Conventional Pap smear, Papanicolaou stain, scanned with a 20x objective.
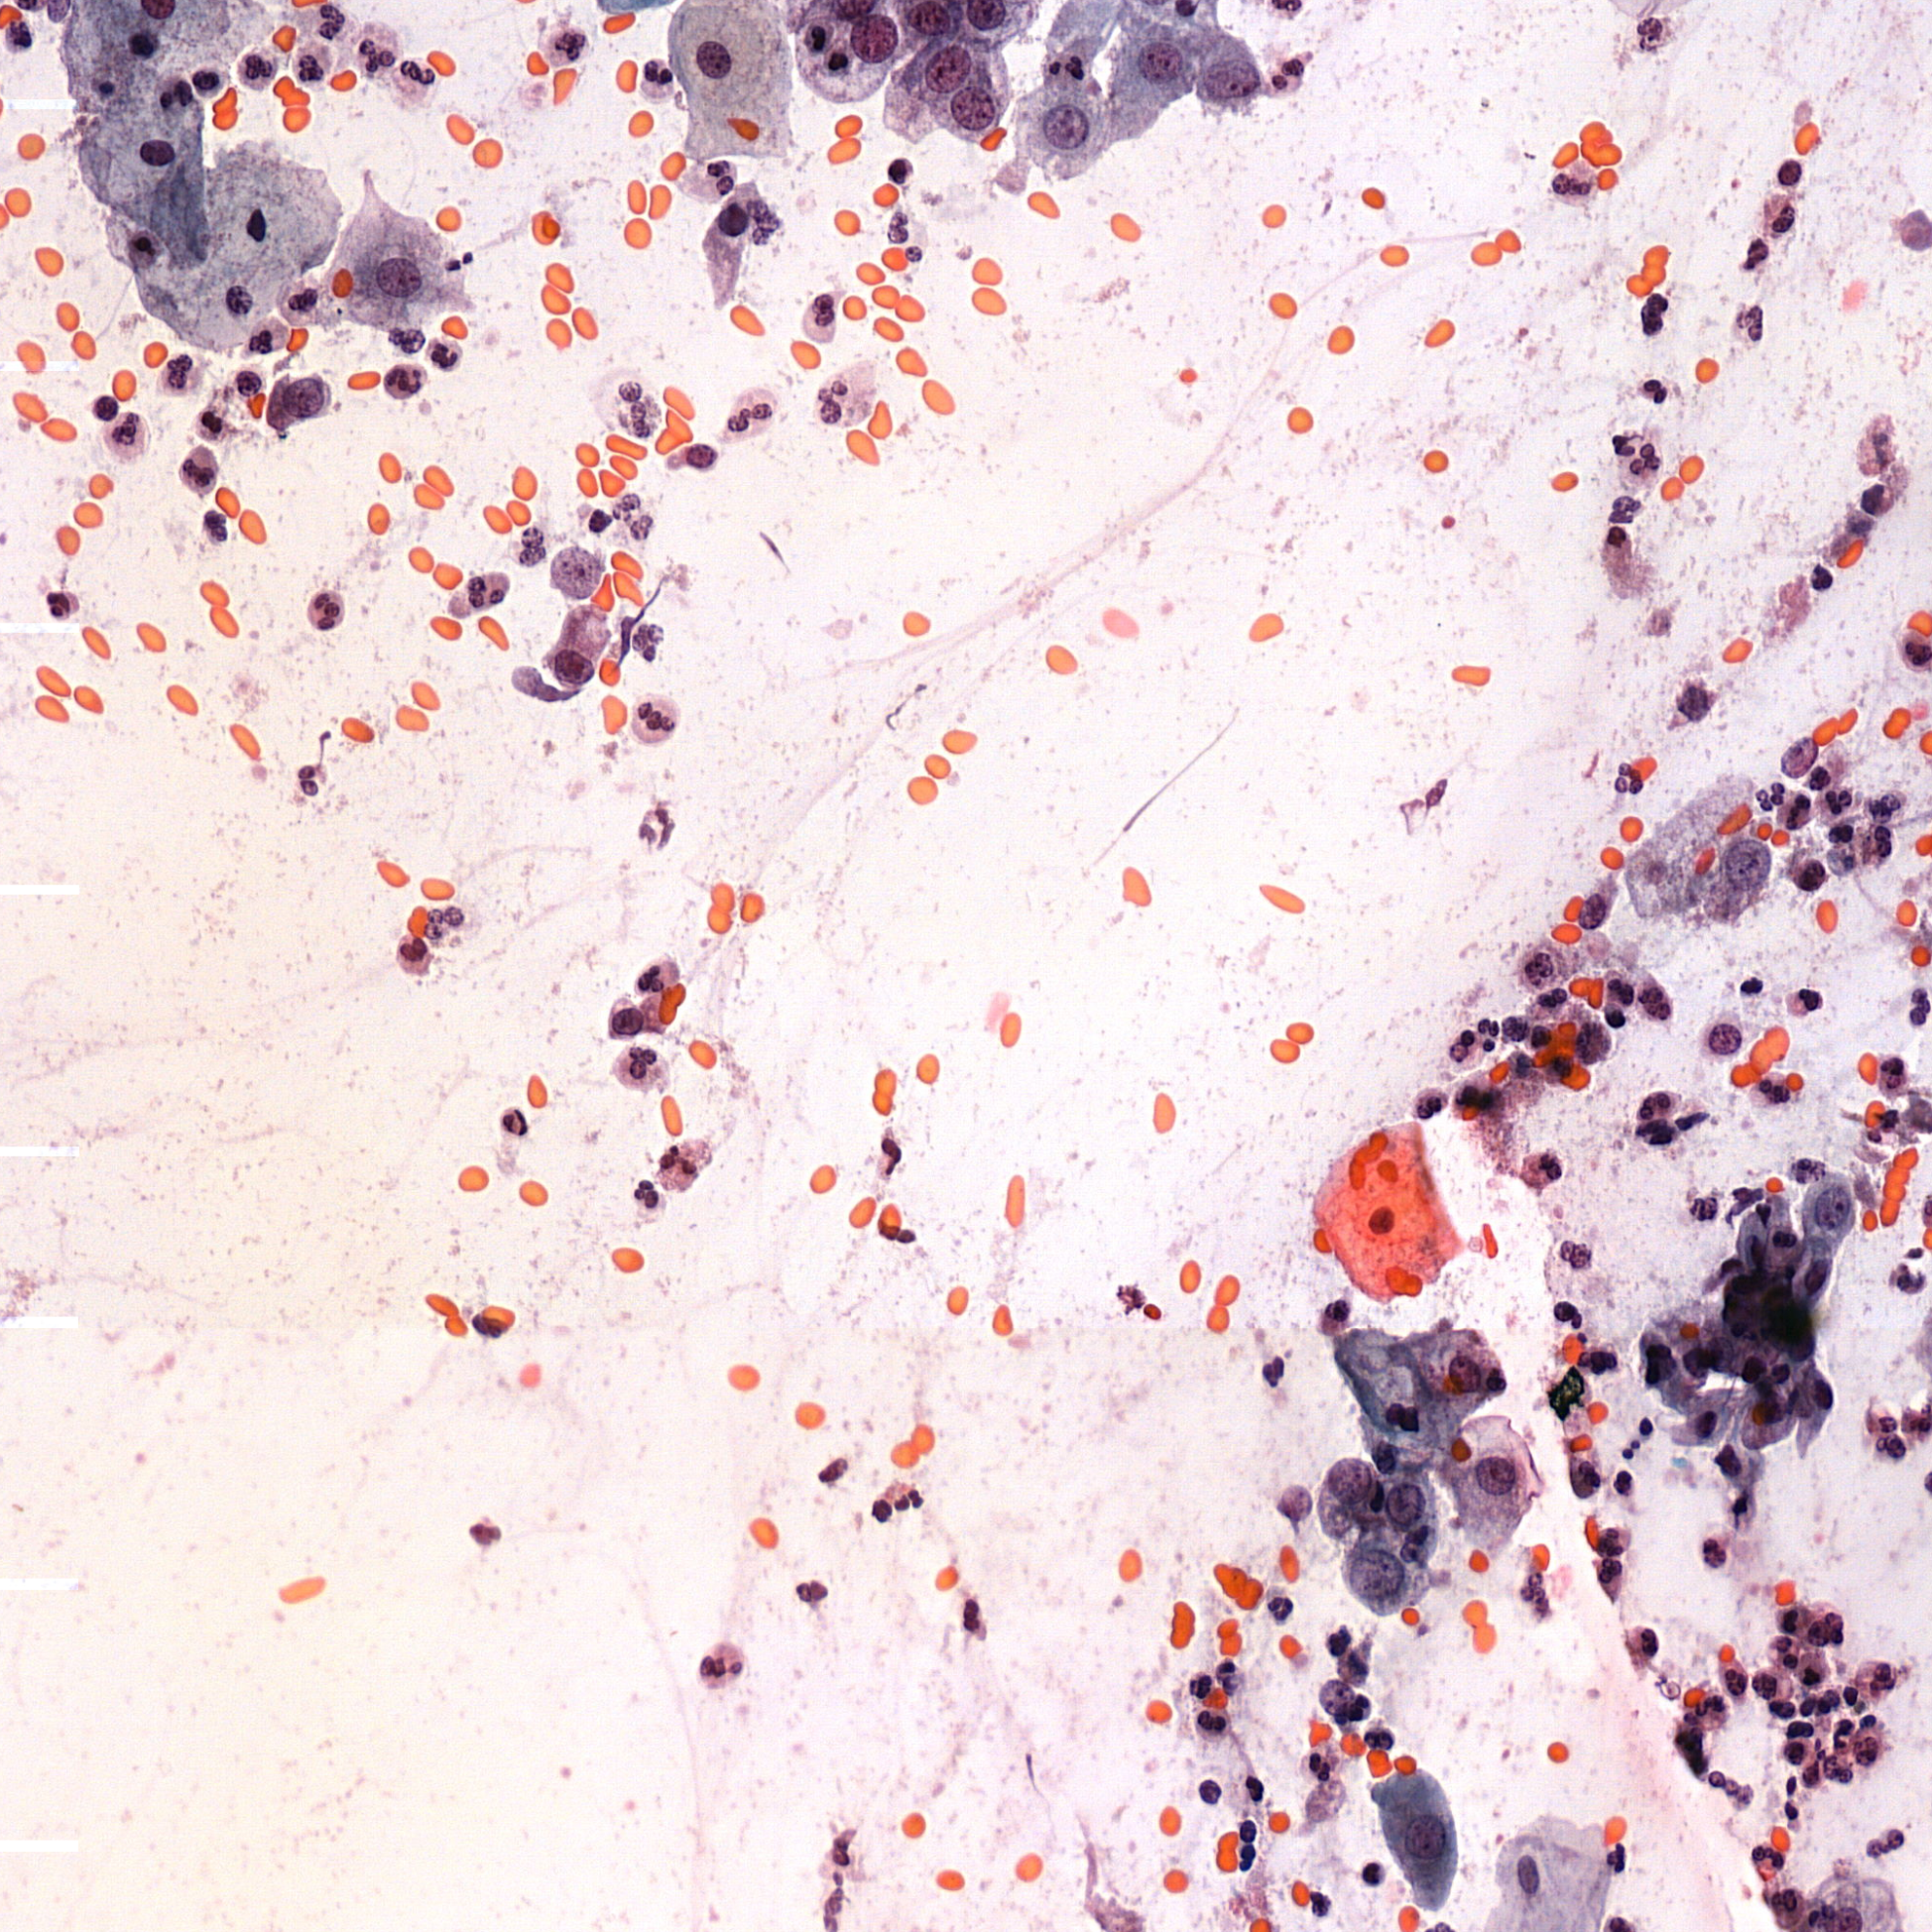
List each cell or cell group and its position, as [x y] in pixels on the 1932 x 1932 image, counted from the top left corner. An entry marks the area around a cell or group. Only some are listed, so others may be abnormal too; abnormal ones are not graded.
Abnormal epithelial cells: [941 61]; [726 62]; [1477 1515]; [1387 1546]
No epithelial abnormality (NILM): [199 185]; [1282 1345]
Unsuitable for assessment: [1877 1863]